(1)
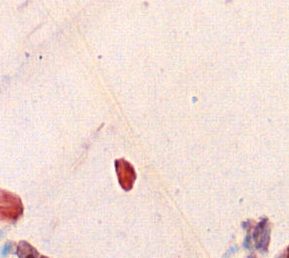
Papanicolaou-stained cervical smear.
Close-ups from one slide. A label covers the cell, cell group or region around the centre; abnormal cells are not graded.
Unsuitable for assessment.
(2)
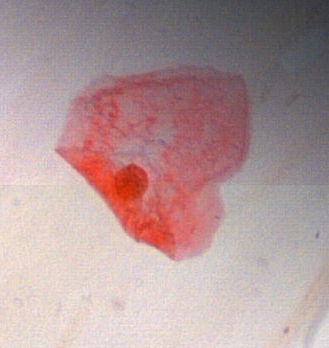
Read as normal, NILM.
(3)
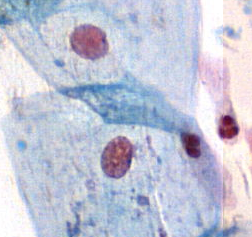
Read as normal, NILM.
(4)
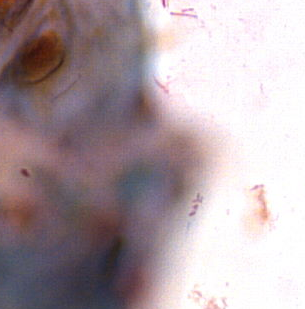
Seen here: unsuitable for assessment.